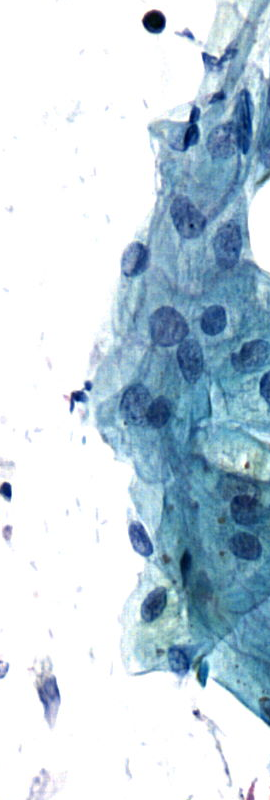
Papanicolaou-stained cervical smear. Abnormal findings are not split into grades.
{"screening_result": "abnormal cells (epithelial cell abnormality)"}